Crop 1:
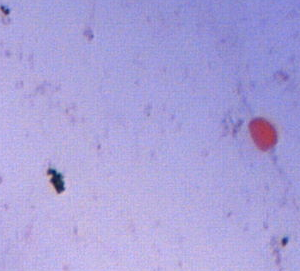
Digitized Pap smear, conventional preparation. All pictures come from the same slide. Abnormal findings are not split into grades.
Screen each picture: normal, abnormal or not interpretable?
Read as not suitable for evaluation.
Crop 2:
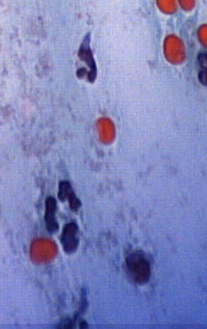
Not suitable for evaluation.
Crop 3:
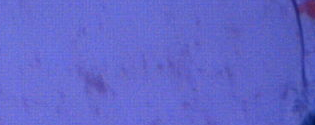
Read as not suitable for evaluation.
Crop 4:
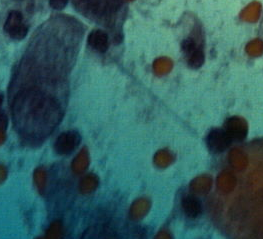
Seen here: not suitable for evaluation.
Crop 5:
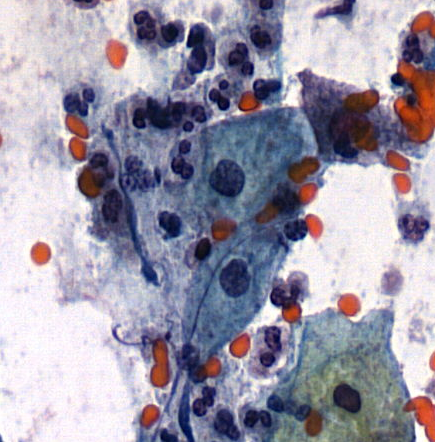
Seen here: normal, NILM.